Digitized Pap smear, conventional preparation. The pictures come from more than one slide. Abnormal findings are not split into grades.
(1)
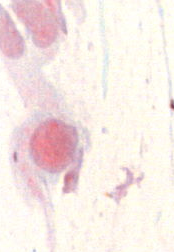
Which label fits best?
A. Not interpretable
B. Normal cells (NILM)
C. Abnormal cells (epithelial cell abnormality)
C. Abnormal cells (epithelial cell abnormality)
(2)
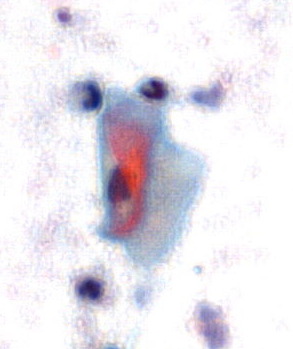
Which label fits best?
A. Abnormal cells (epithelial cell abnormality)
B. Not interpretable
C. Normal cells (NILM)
B. Not interpretable
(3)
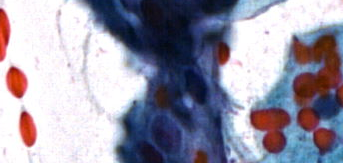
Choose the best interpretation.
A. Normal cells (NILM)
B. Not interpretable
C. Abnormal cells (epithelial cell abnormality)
C. Abnormal cells (epithelial cell abnormality)